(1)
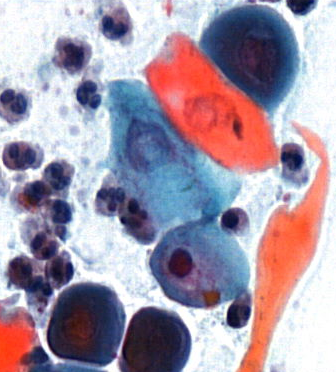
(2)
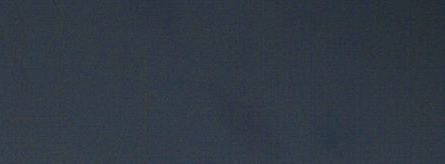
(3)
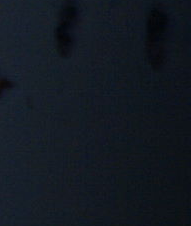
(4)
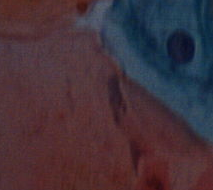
Papanicolaou-stained cervical smear.
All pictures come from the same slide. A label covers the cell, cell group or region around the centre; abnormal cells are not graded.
Image 1: abnormal cells (epithelial cell abnormality)
Image 2: unsuitable for assessment
Image 3: unsuitable for assessment
Image 4: unsuitable for assessment